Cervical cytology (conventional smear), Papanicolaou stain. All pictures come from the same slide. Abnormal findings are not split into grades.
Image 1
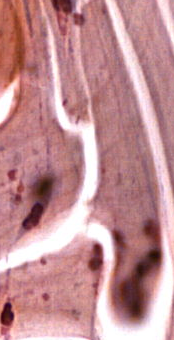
Unsuitable for assessment.
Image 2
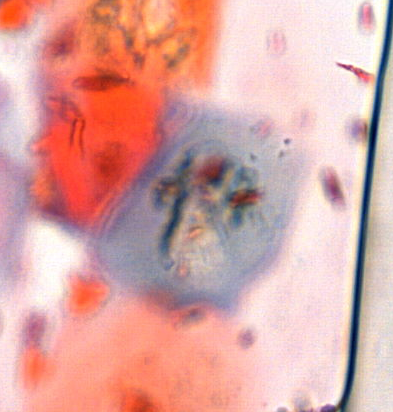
Classified as unsuitable for assessment.
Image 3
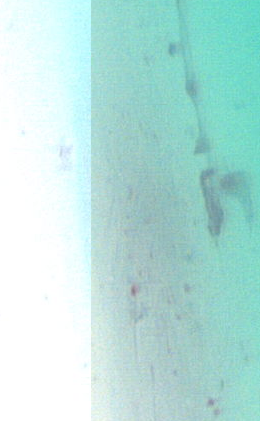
Read as unsuitable for assessment.
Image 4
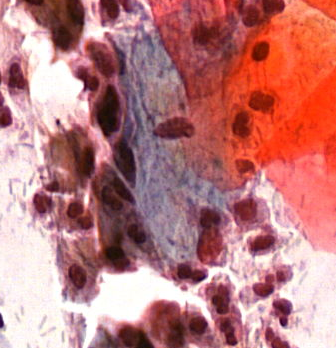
Classified as normal, NILM.
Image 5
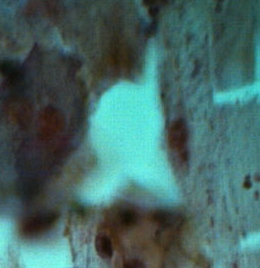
Interpretation: unsuitable for assessment.